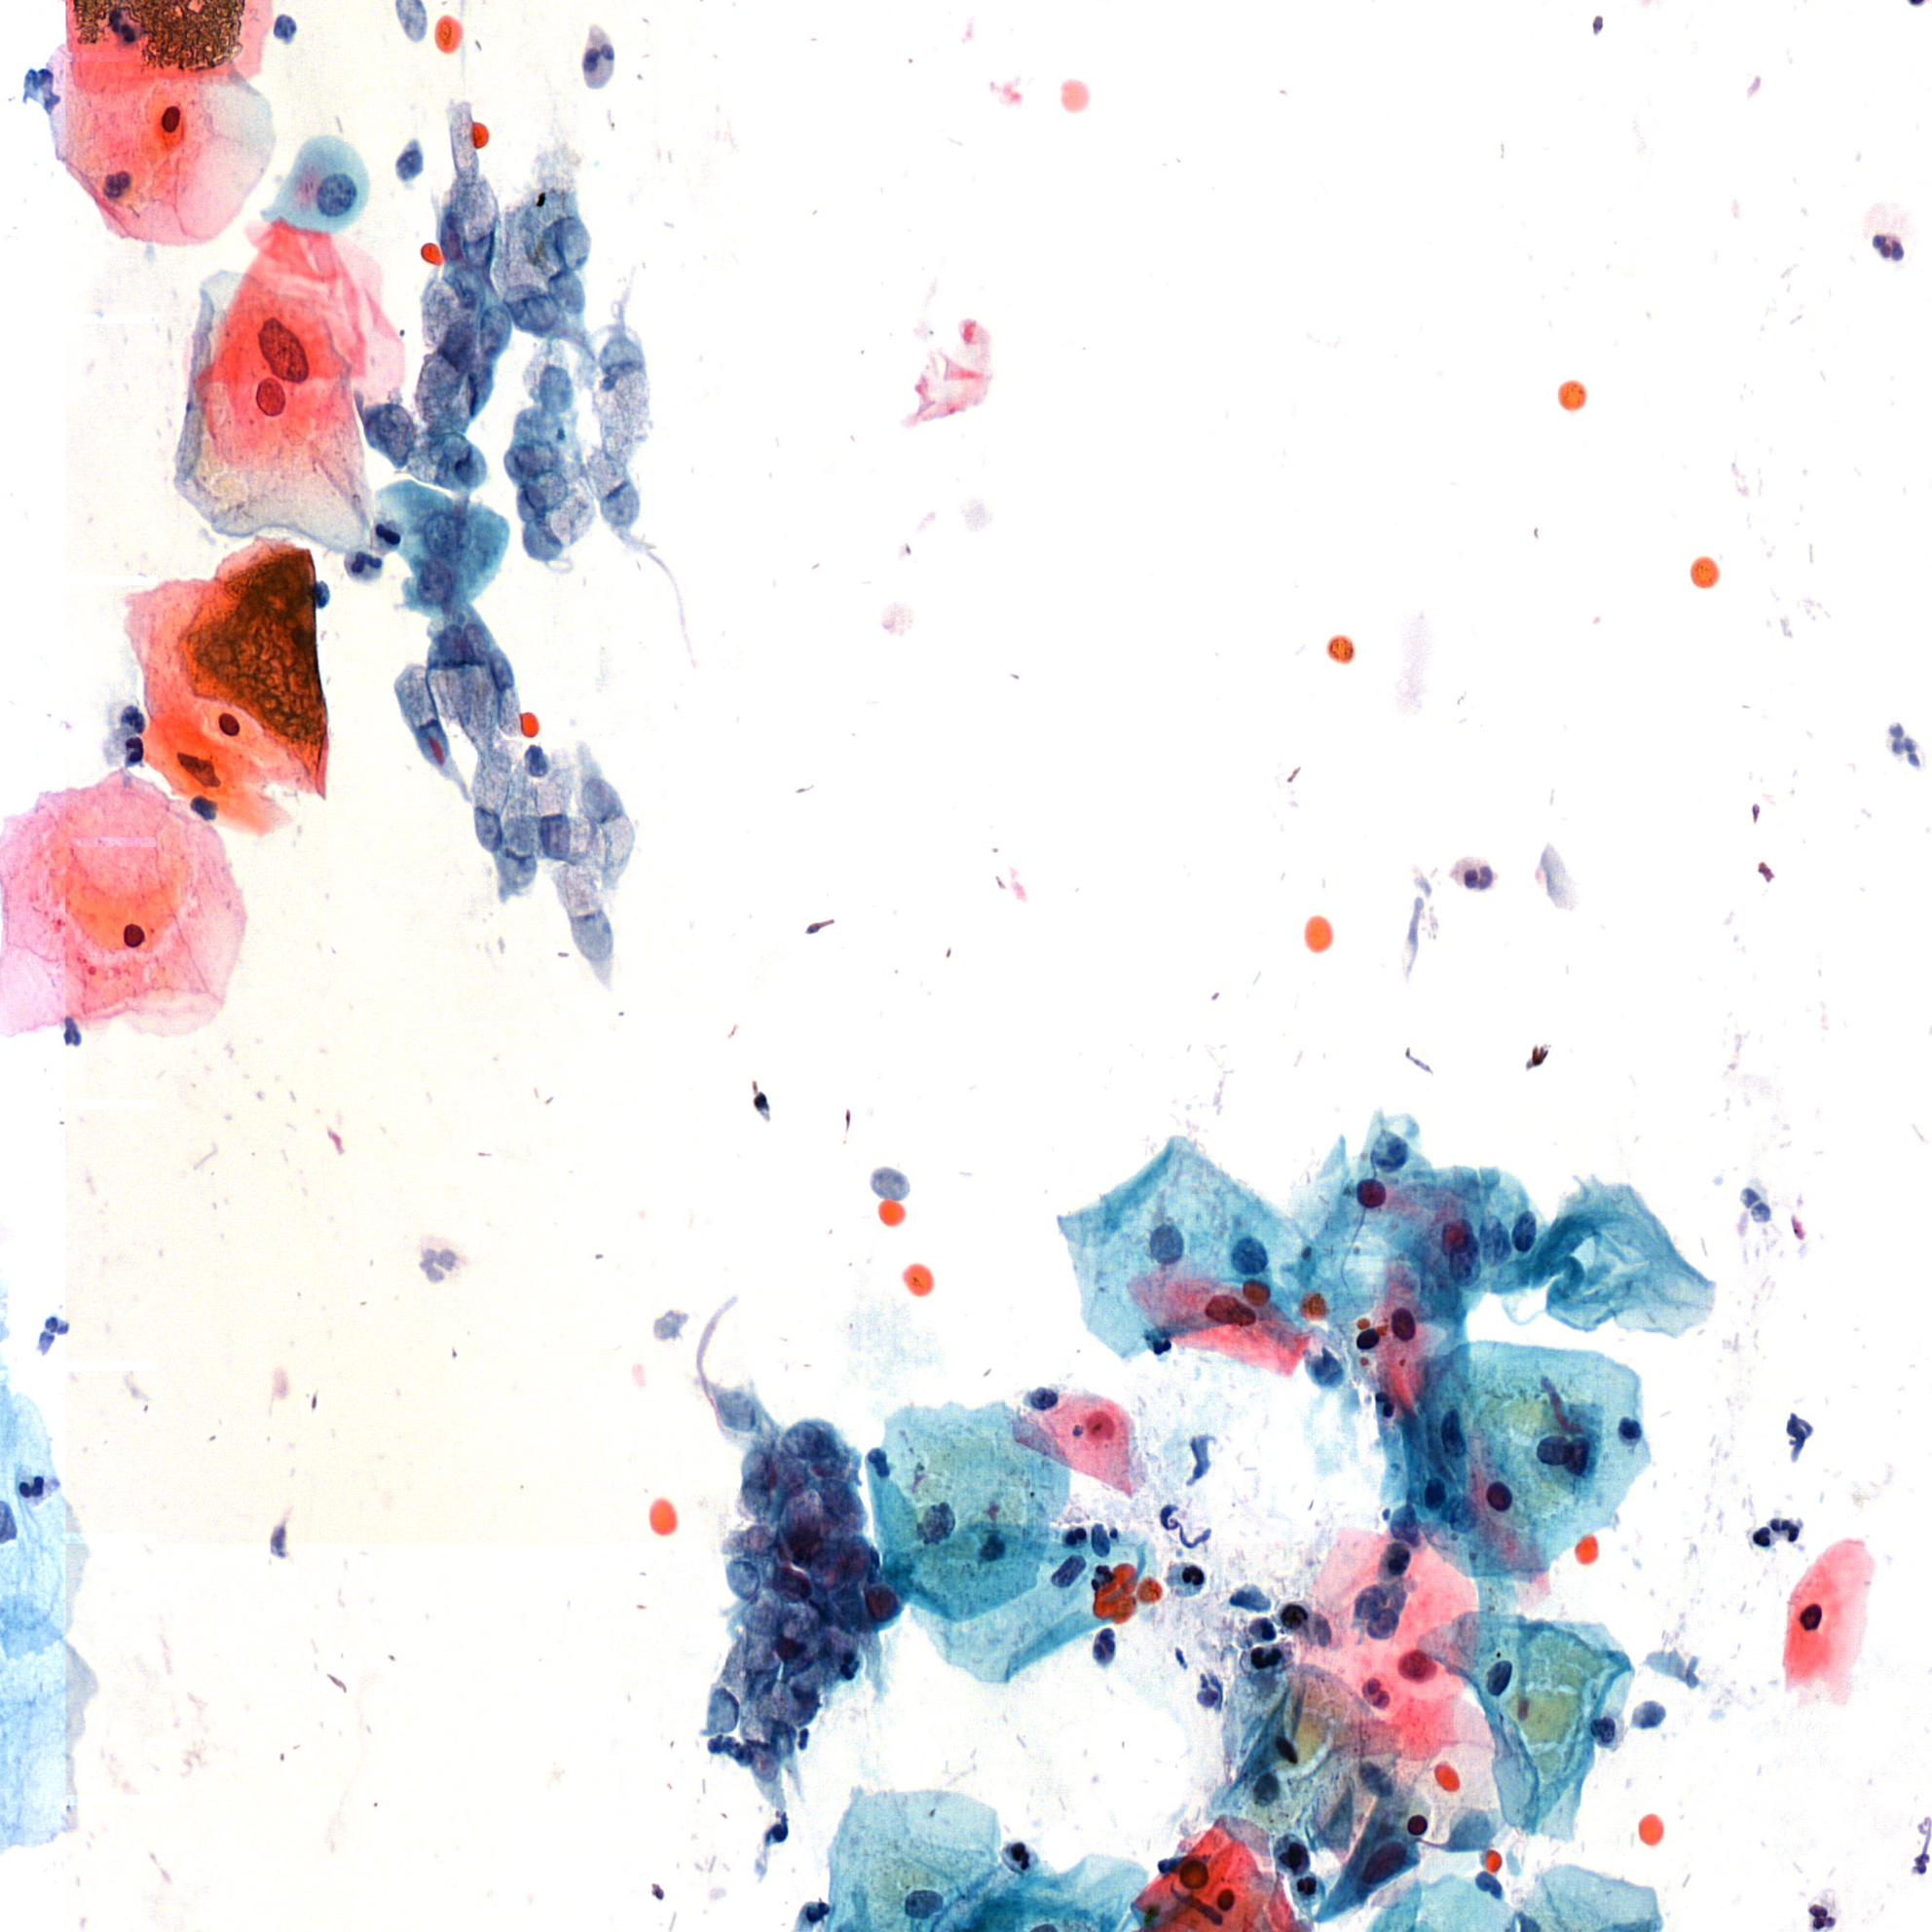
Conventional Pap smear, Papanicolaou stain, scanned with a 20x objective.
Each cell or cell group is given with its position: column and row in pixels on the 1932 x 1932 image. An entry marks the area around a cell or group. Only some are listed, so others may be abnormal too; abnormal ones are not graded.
Normal, NILM: column 167, row 166; column 510, row 272; column 165, row 882; column 999, row 1541